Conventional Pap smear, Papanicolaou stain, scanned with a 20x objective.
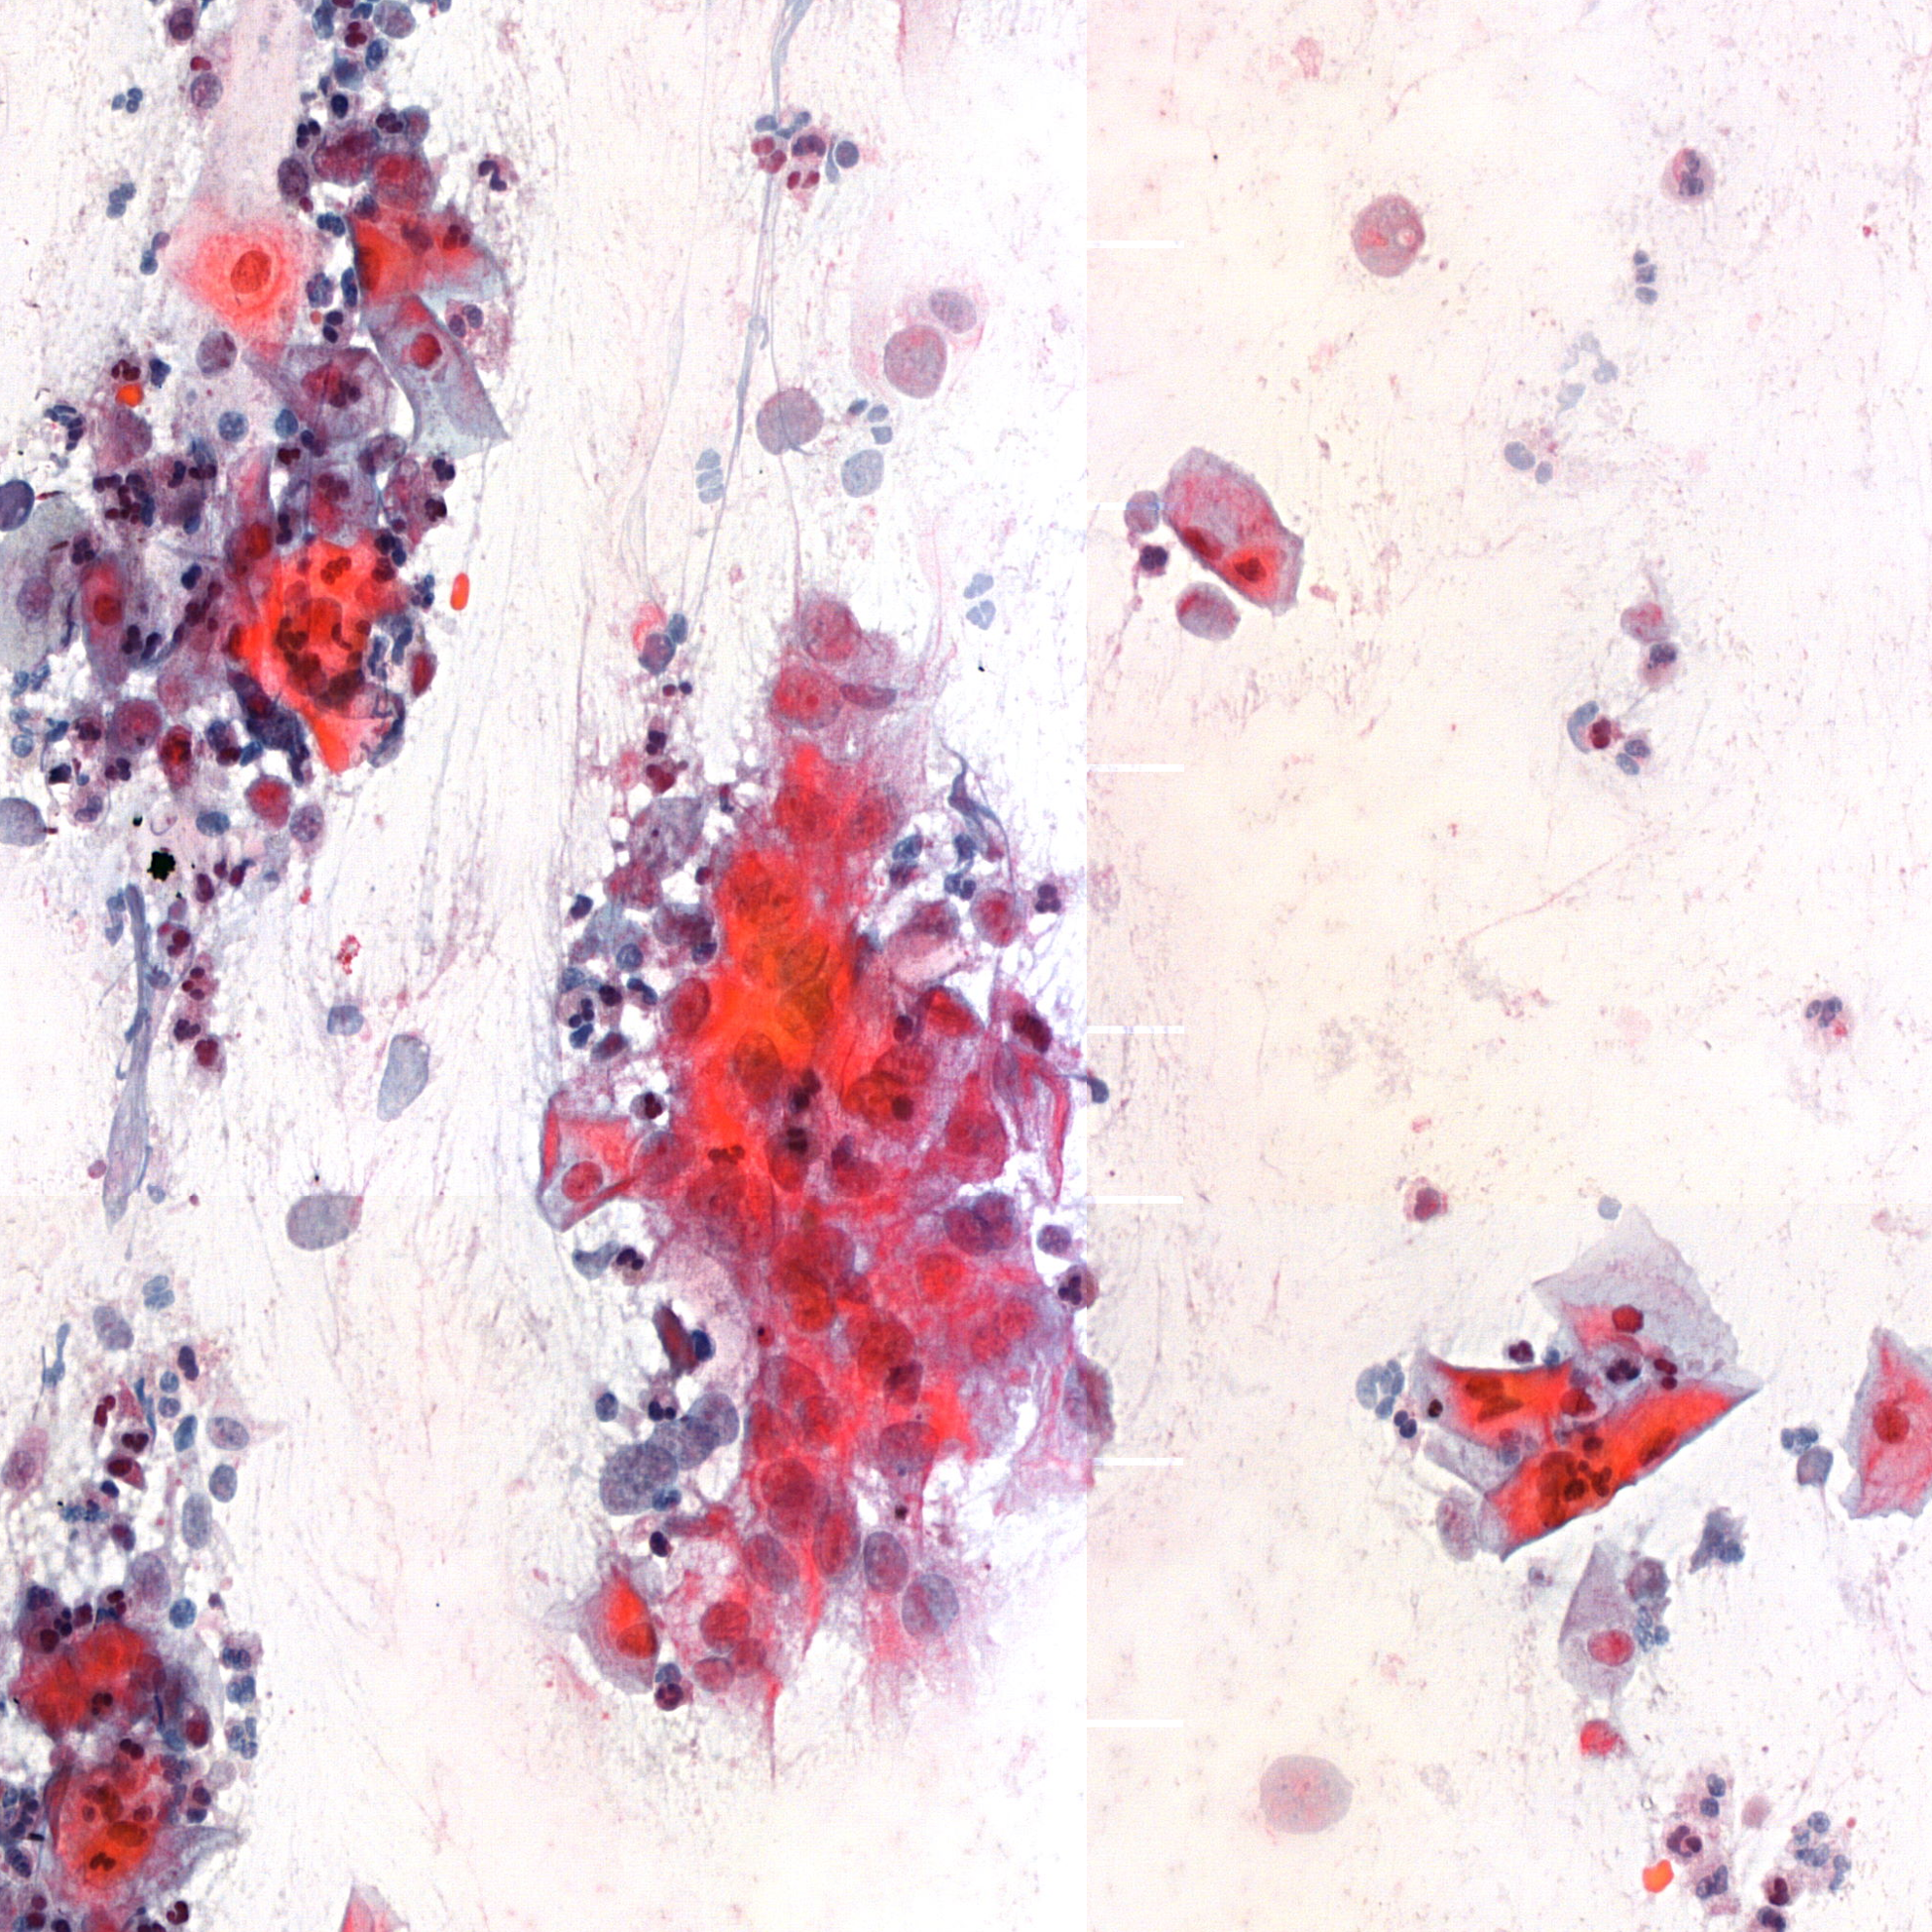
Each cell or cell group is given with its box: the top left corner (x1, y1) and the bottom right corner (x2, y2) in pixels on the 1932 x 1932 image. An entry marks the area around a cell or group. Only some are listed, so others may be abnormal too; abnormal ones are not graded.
Epithelial cell abnormality at x1=119, y1=445, x2=488, y2=850
Not interpretable at x1=73, y1=707, x2=291, y2=941
Epithelial cell abnormality at x1=770, y1=1475, x2=1051, y2=1774
Epithelial cell abnormality at x1=0, y1=1486, x2=267, y2=1837
Not interpretable at x1=0, y1=1665, x2=280, y2=1932